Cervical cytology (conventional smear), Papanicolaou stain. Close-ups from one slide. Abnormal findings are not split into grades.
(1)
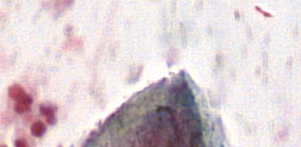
{"screening_result": "not interpretable"}
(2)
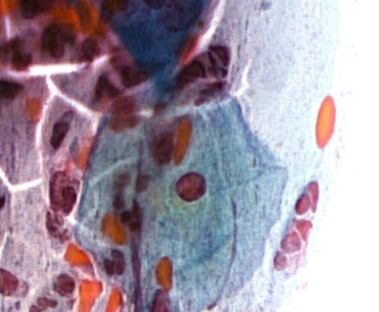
{"screening_result": "normal cells (NILM)"}
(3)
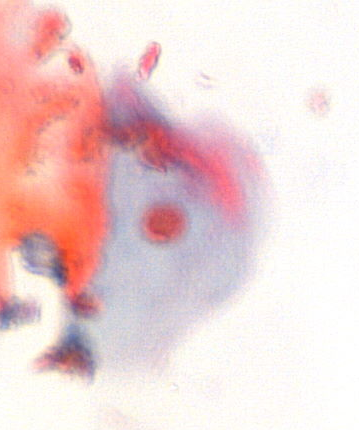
{"screening_result": "not interpretable"}